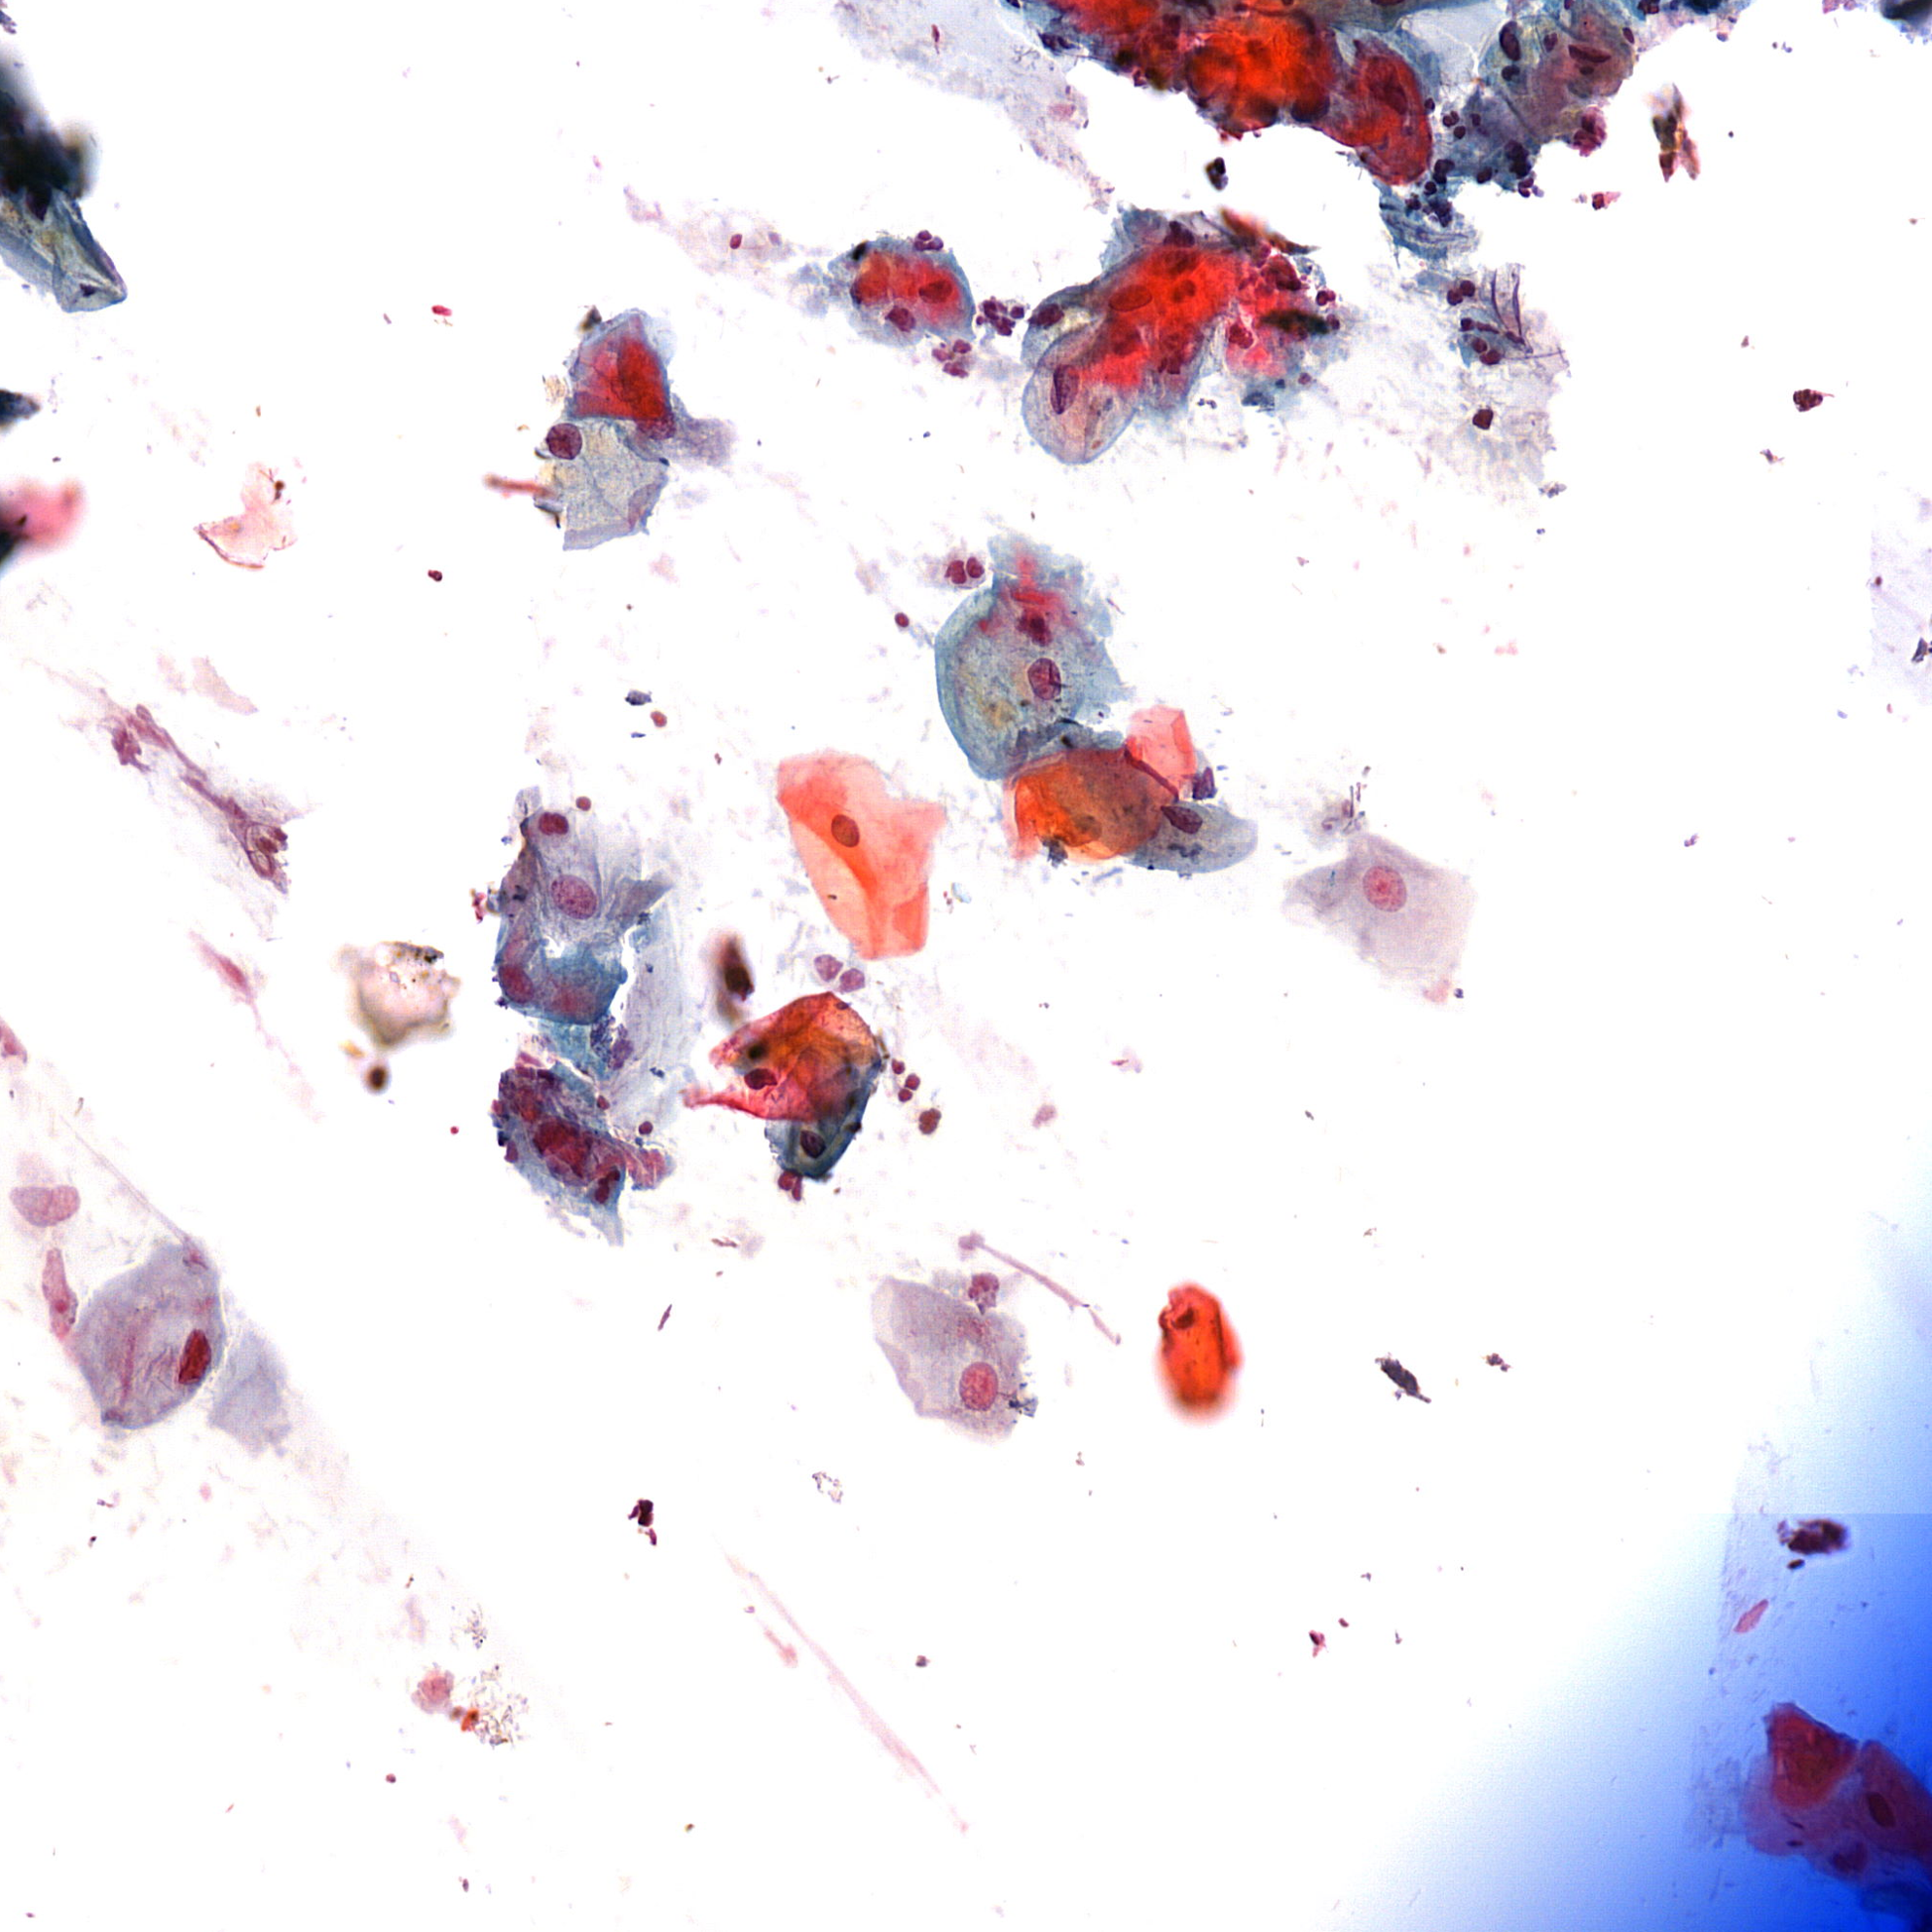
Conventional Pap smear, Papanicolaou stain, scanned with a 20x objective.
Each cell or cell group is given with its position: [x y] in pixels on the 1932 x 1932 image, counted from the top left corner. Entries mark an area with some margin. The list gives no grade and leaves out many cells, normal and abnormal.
1. Normal, NILM: [1558 64]
2. Abnormal epithelial cells: [1109 372]
3. Normal, NILM: [607 509]
4. Normal, NILM: [820 1098]
5. Normal, NILM: [172 1336]
6. Normal, NILM: [954 1358]